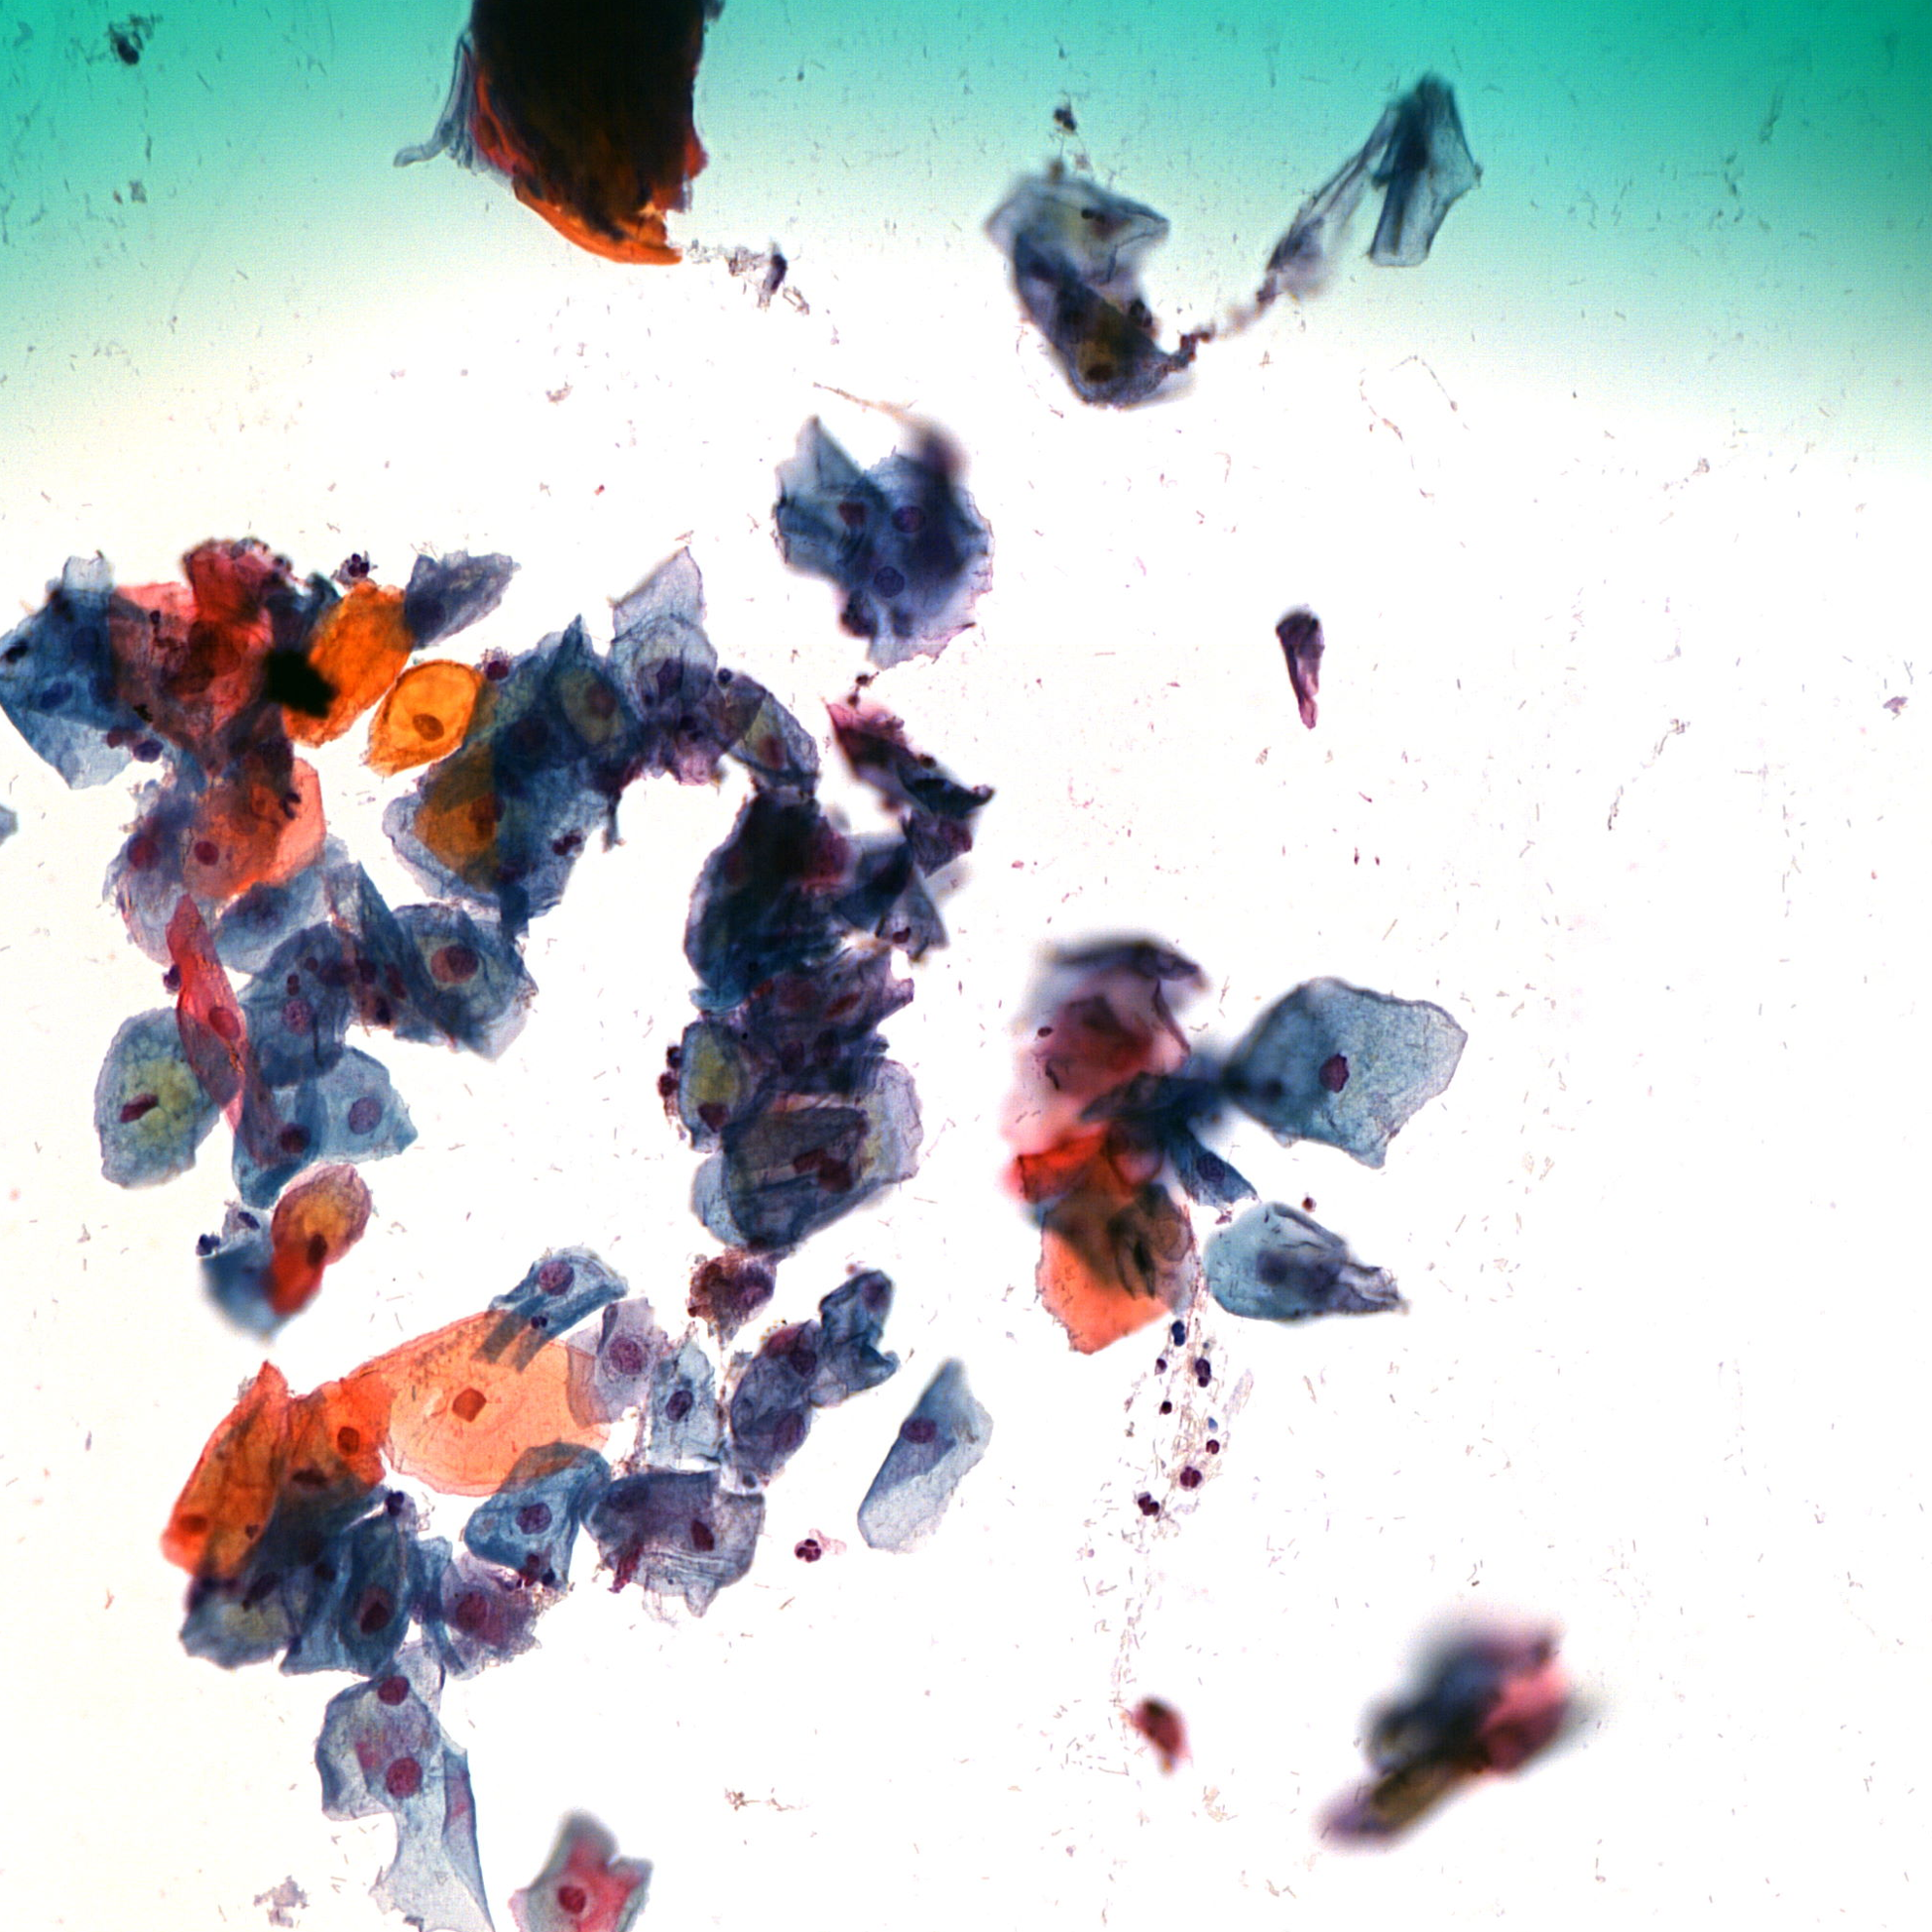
Papanicolaou-stained cervical smear.
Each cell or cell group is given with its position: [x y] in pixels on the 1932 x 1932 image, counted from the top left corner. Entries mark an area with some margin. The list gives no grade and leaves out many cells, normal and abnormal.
Abnormal cells (epithelial cell abnormality): [500 1612]
Normal, NILM: [131 675]; [200 865]; [1339 1071]
Not suitable for evaluation: [882 545]; [1469 1728]; [583 1881]